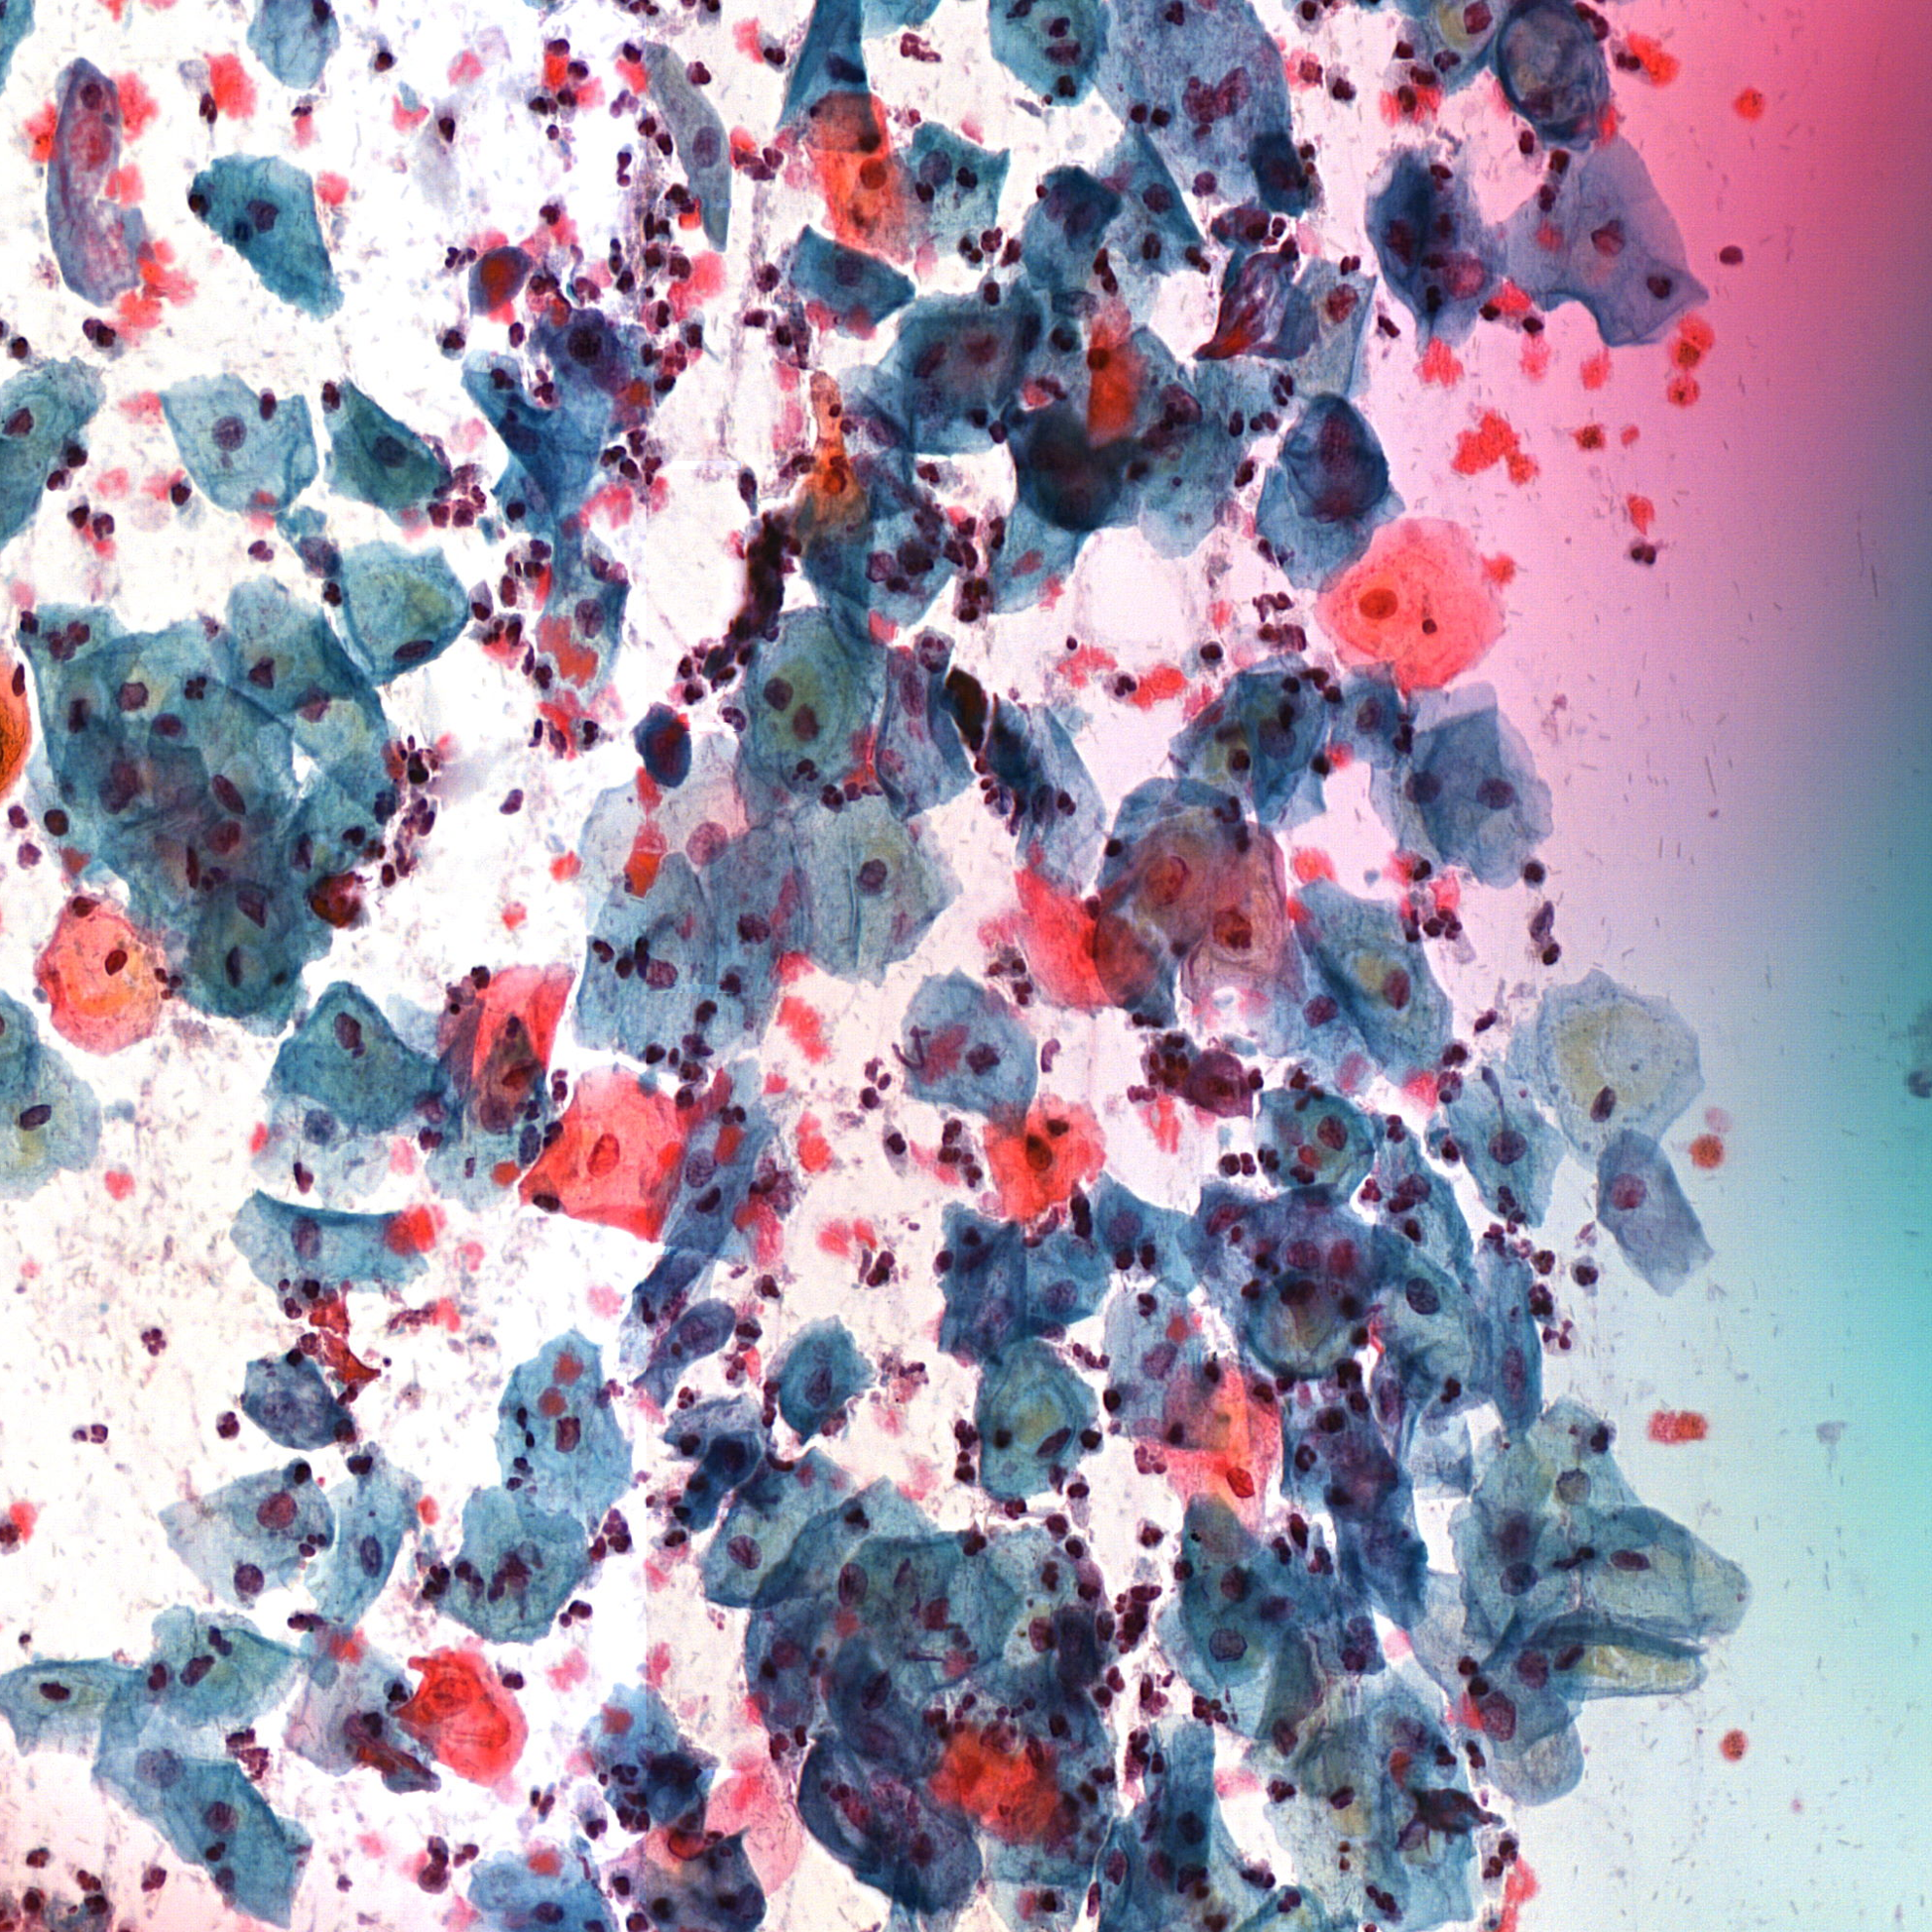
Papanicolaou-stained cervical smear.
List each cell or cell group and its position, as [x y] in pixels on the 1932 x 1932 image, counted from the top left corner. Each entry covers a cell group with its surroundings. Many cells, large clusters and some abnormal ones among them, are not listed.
Normal, NILM at [12 31]
Normal, NILM at [1084 227]
Normal, NILM at [271 238]
Normal, NILM at [959 370]
Normal, NILM at [1325 495]
Normal, NILM at [1464 796]
Normal, NILM at [972 1053]
Normal, NILM at [47 1090]
Normal, NILM at [1340 1139]
Normal, NILM at [1653 1209]
Normal, NILM at [327 1255]
Normal, NILM at [1334 1282]
Normal, NILM at [1471 1308]
Normal, NILM at [1170 1381]
Normal, NILM at [536 1488]
Normal, NILM at [799 1552]
Normal, NILM at [1598 1605]
Normal, NILM at [1260 1625]
Normal, NILM at [1390 1789]
Normal, NILM at [858 1853]